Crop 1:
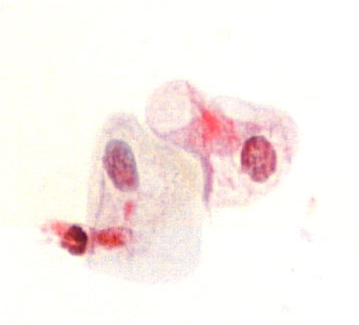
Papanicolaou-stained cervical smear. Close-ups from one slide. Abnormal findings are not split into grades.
{"screening_result": "abnormal cells (epithelial cell abnormality)"}
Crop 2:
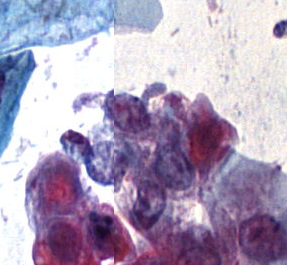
{"screening_result": "abnormal cells (epithelial cell abnormality)"}
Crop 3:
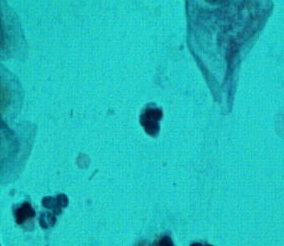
{"screening_result": "not interpretable"}
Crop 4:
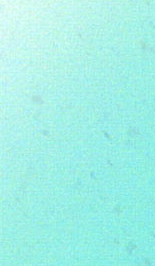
{"screening_result": "not interpretable"}
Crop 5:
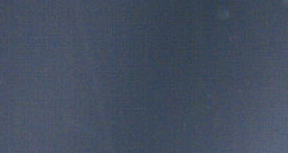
{"screening_result": "not interpretable"}
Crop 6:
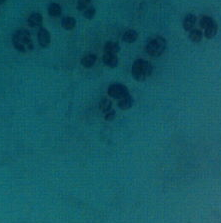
{"screening_result": "not interpretable"}
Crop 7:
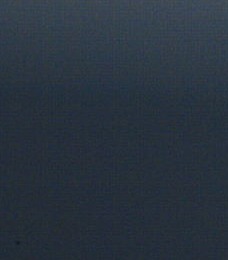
{"screening_result": "not interpretable"}
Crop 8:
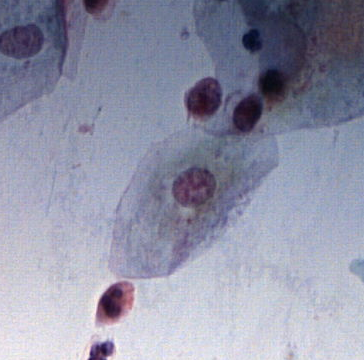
{"screening_result": "normal cells (NILM)"}